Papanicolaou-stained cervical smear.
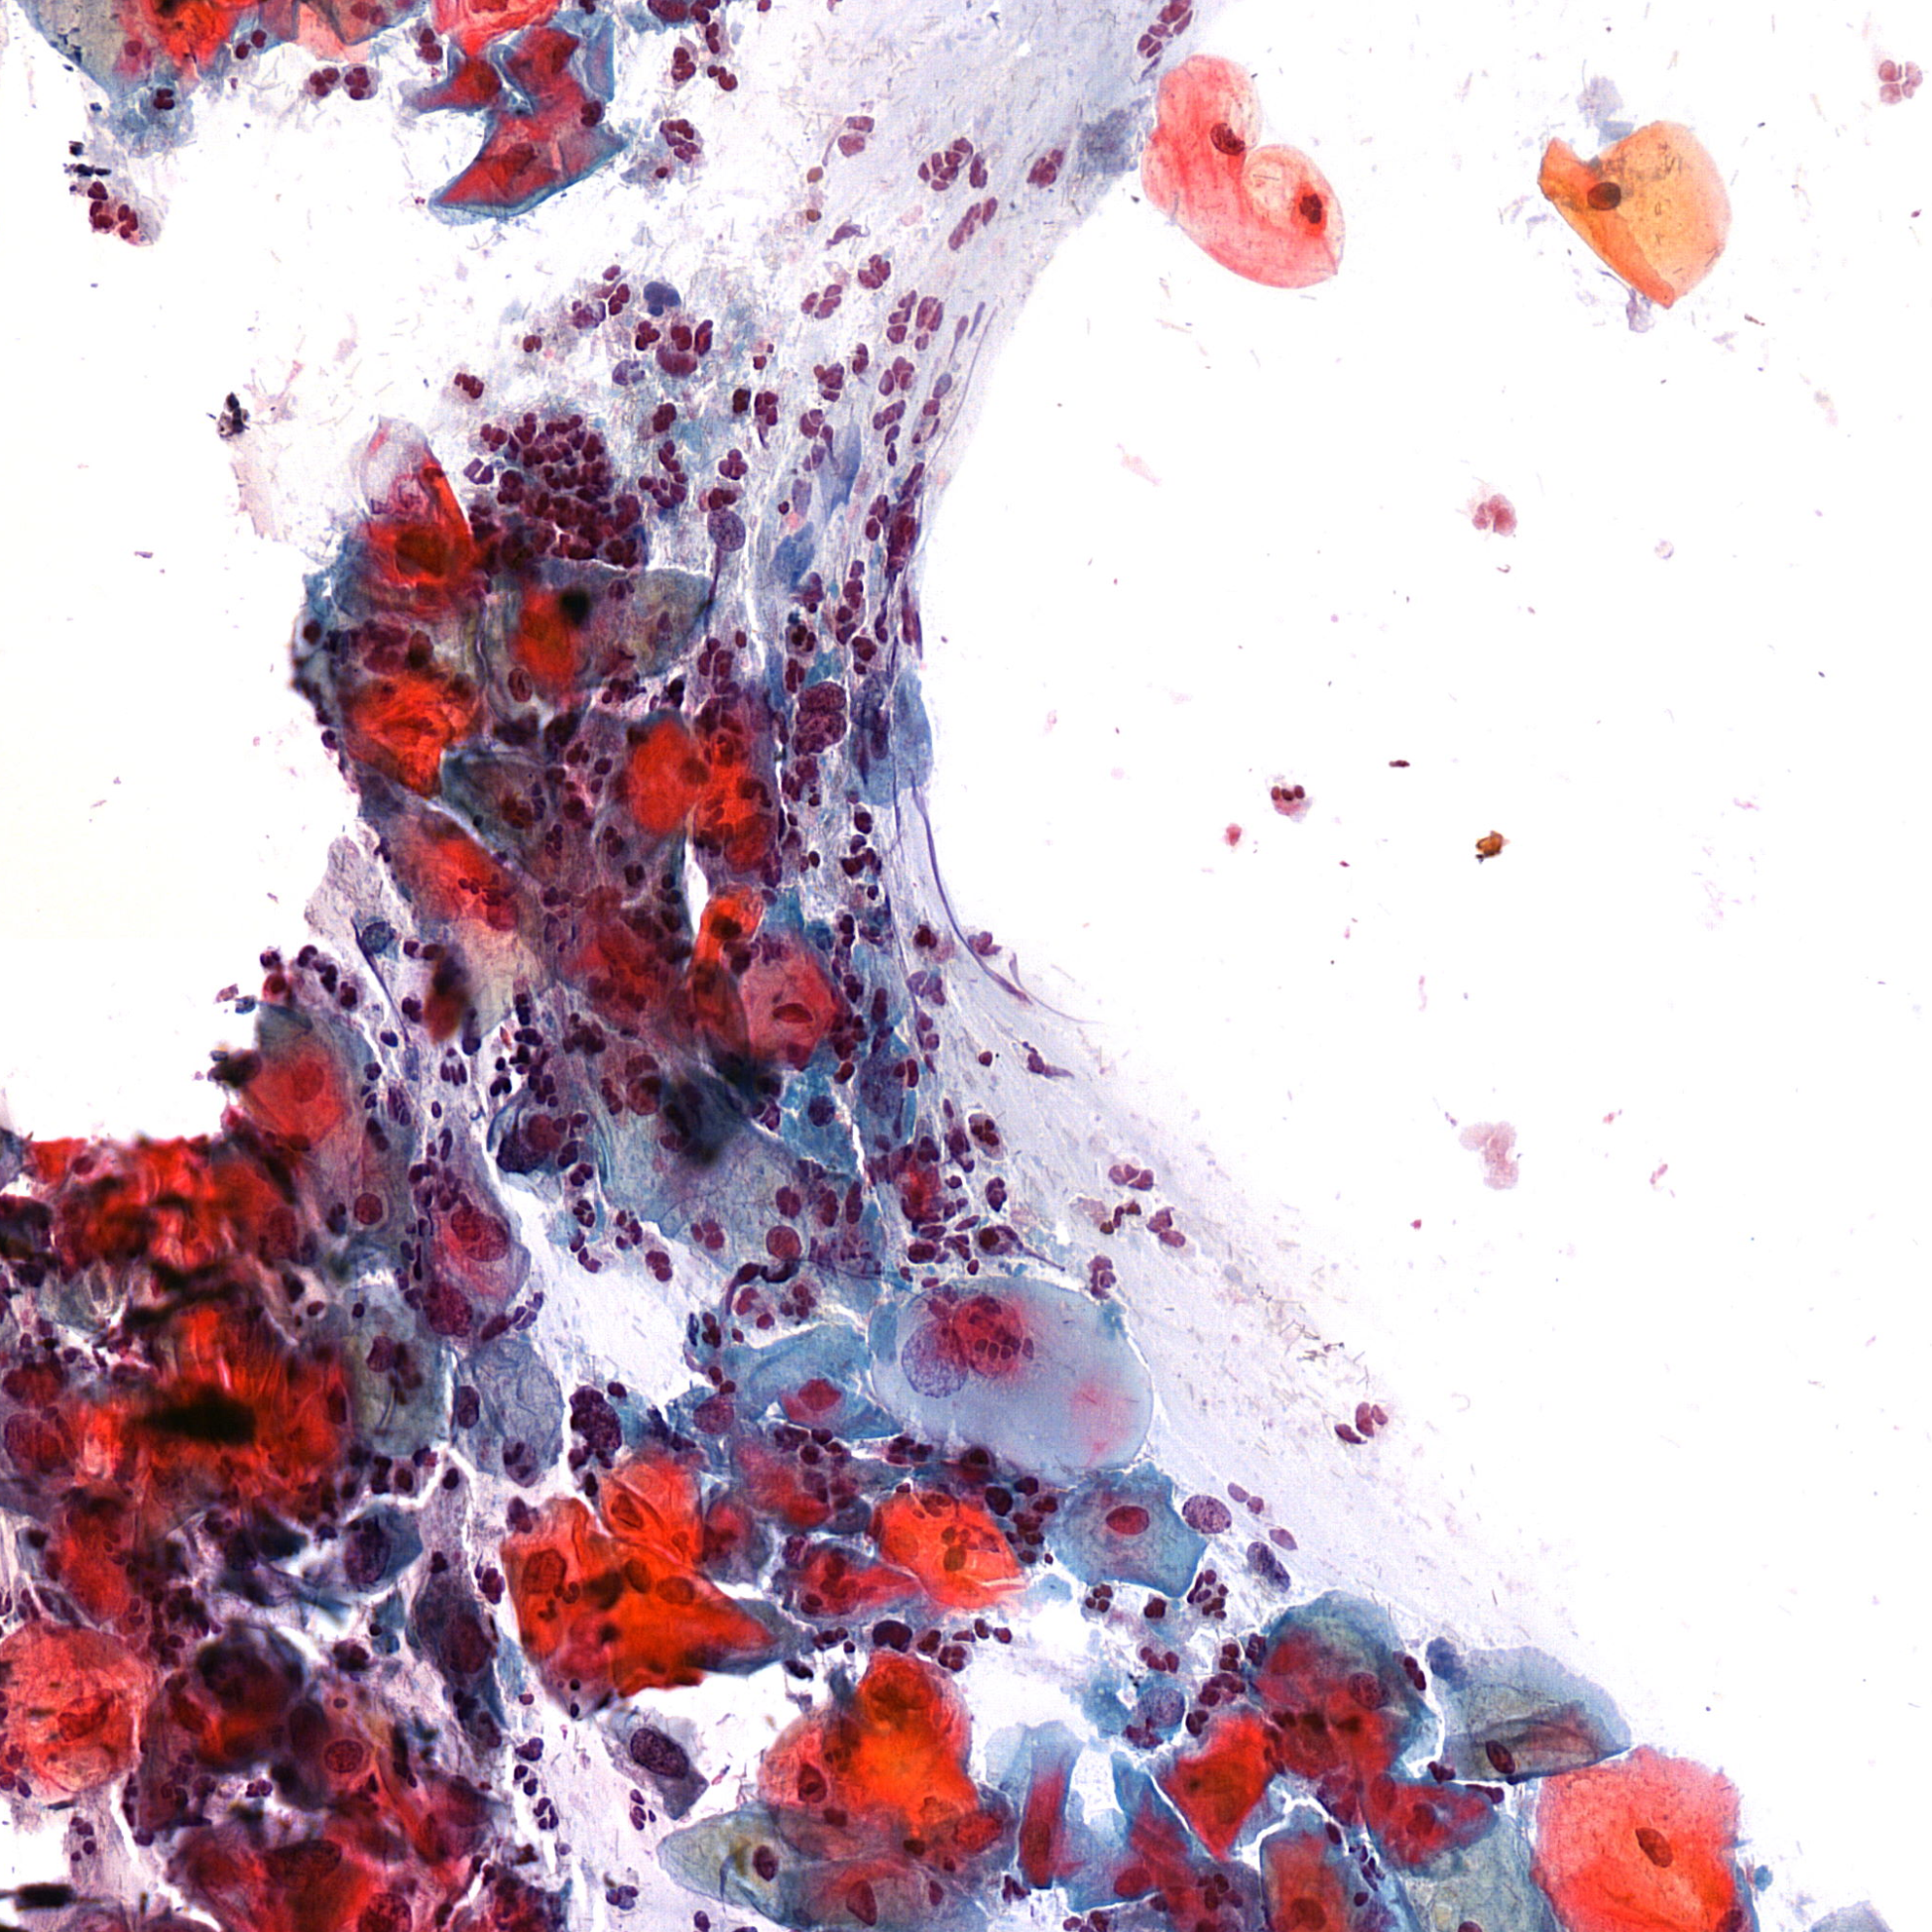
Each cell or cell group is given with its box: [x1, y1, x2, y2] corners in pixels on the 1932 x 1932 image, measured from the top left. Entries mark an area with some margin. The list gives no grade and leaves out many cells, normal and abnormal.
Not interpretable at [0, 0, 280, 183]
Normal, NILM at [1152, 1508, 1520, 1855]
Normal, NILM at [1348, 1559, 1714, 1871]